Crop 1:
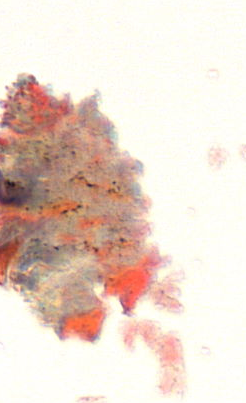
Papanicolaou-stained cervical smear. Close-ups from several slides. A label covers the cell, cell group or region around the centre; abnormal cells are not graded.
Seen here: not suitable for evaluation.
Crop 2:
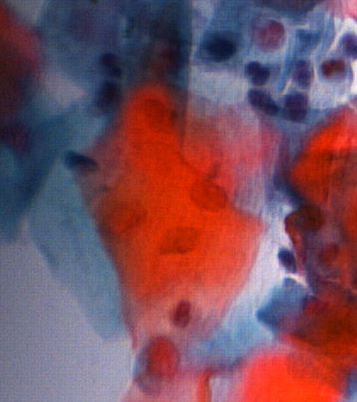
Read as normal, NILM.
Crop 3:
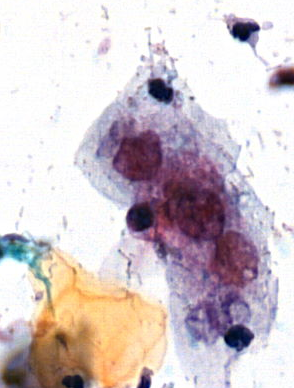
Epithelial cell abnormality.